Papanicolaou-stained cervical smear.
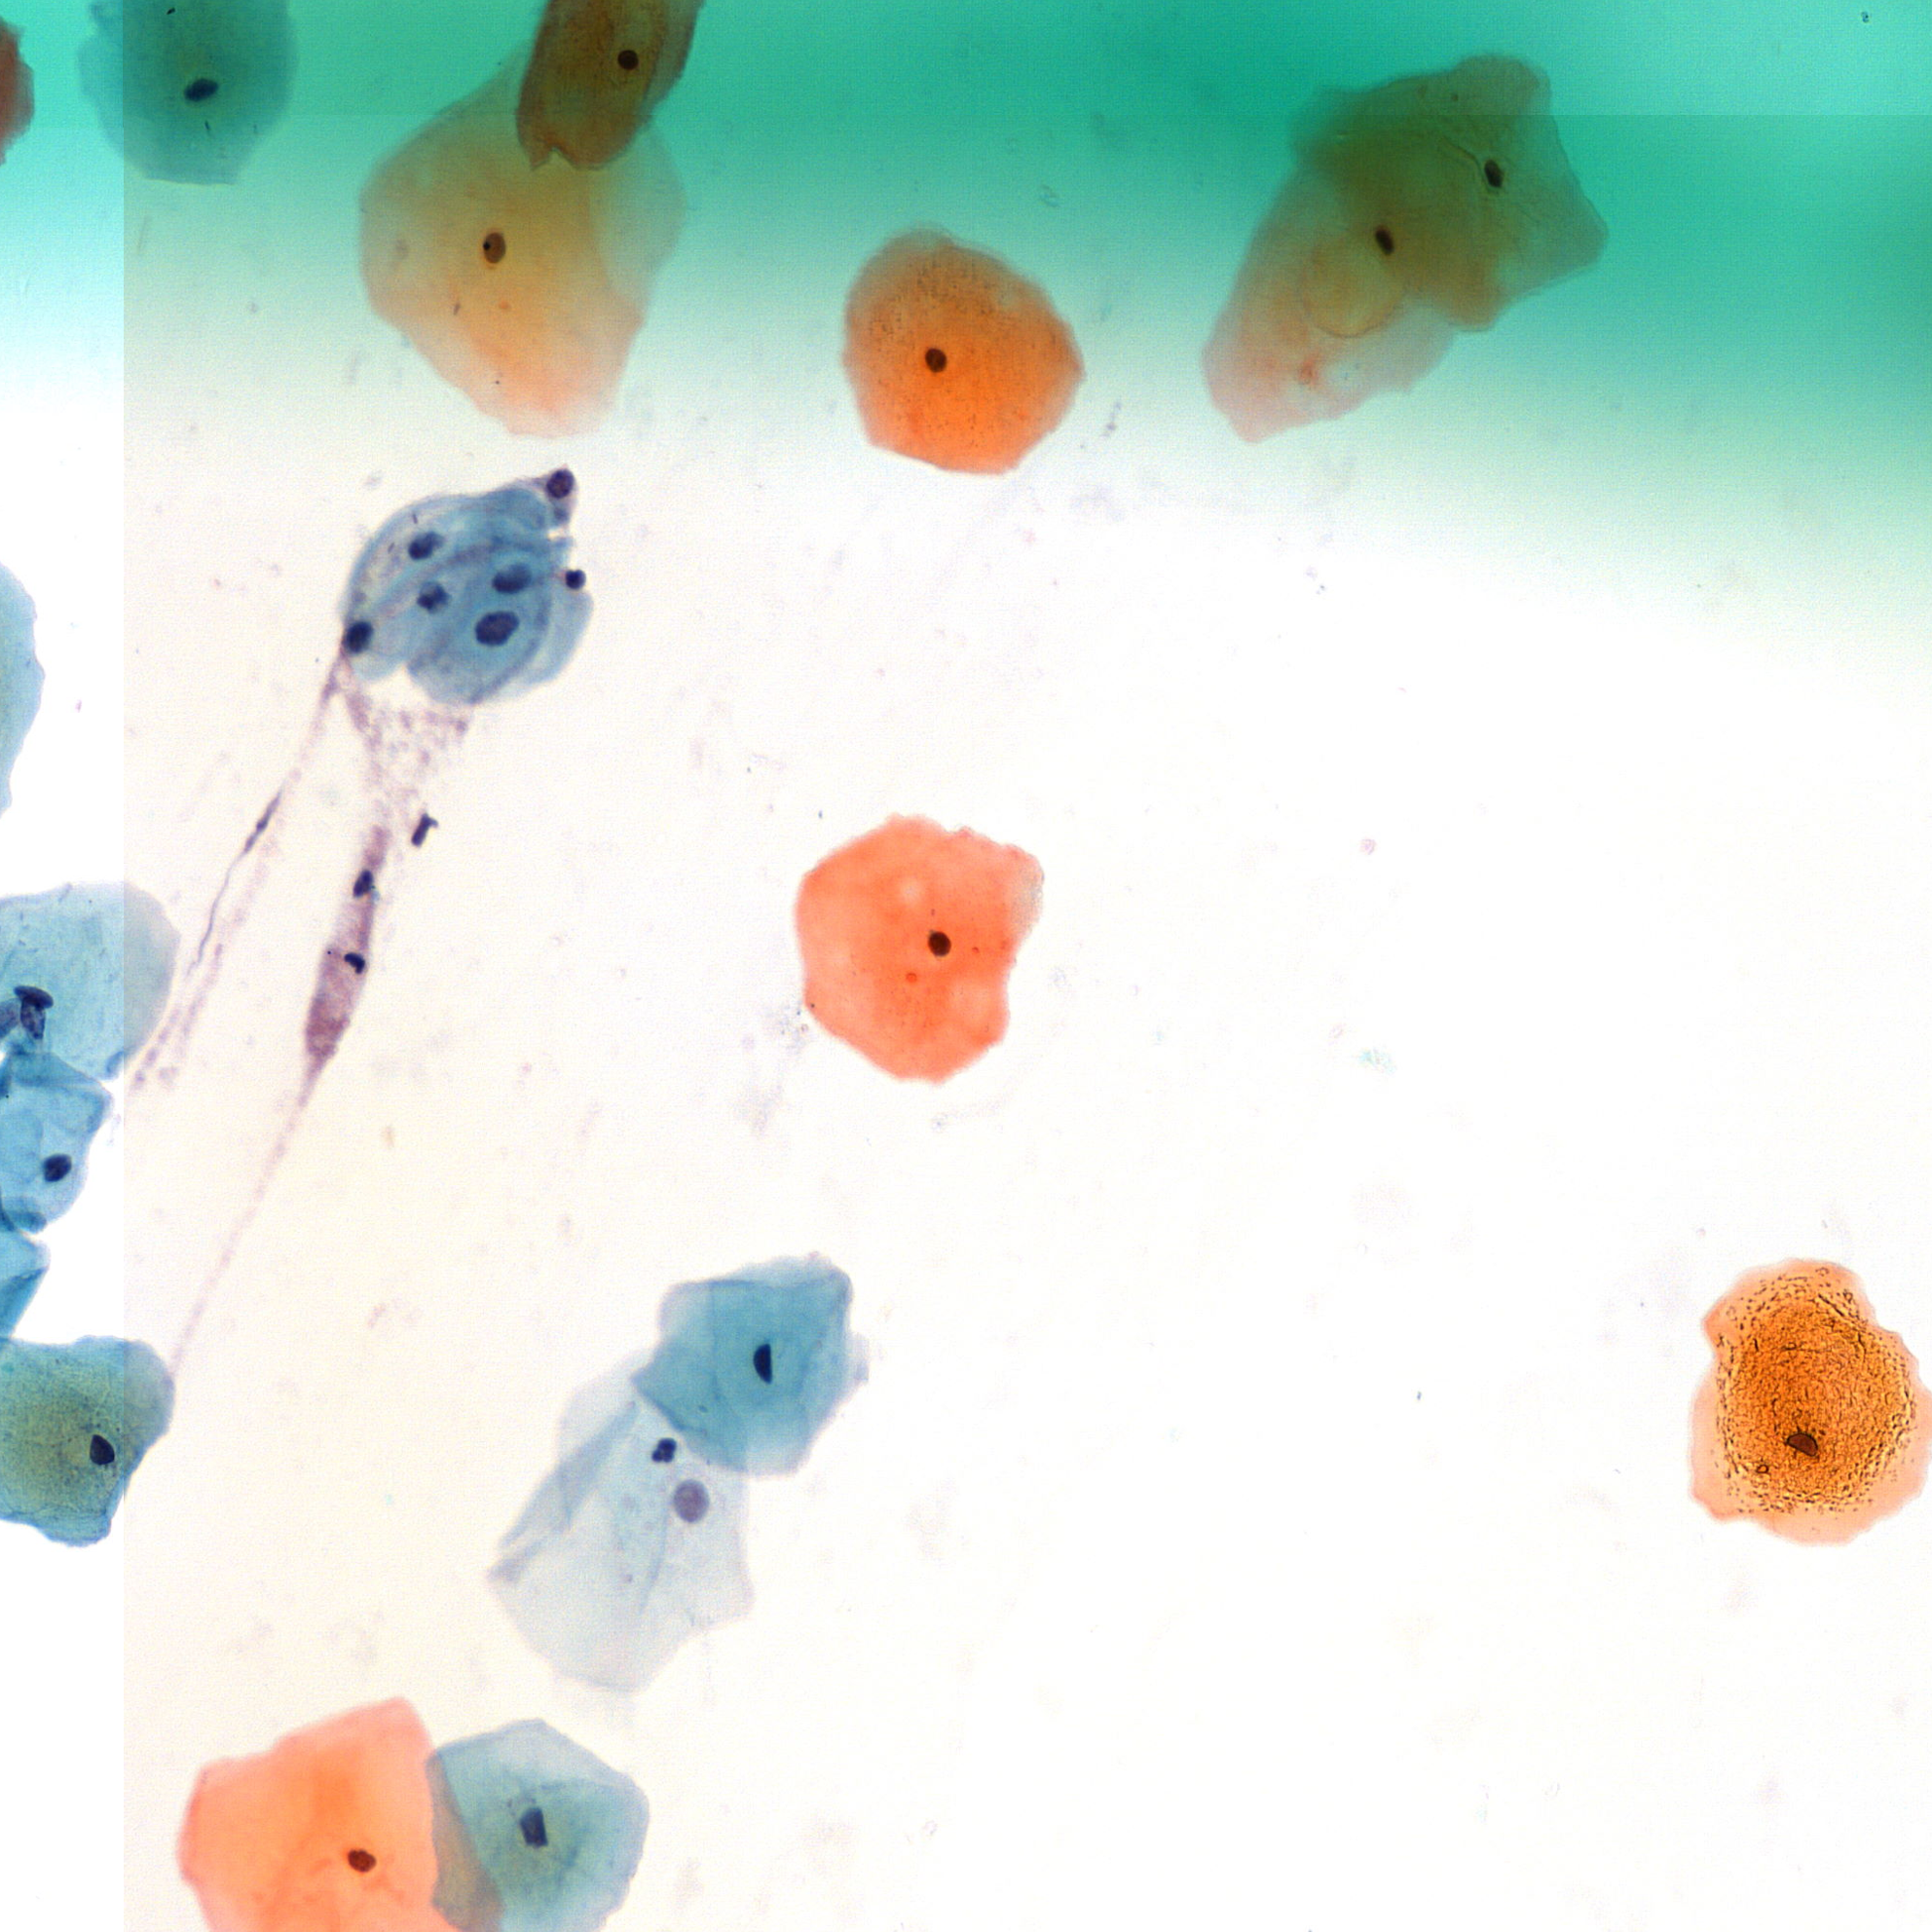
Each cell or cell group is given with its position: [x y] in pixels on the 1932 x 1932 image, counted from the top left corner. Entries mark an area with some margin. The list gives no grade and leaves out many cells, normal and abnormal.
Normal cells (NILM) at [967 378]
Epithelial cell abnormality at [464 596]
Normal cells (NILM) at [919 951]
Normal cells (NILM) at [79 1100]
Normal cells (NILM) at [1765 1407]
Normal cells (NILM) at [87 1431]